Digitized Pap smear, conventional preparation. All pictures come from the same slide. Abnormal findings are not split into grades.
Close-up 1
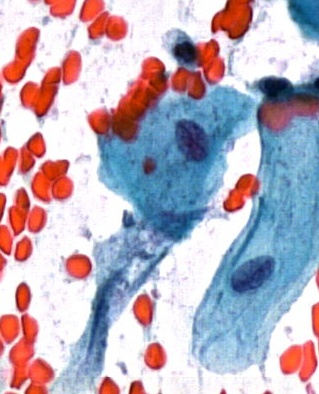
Interpretation: abnormal cells (epithelial cell abnormality).
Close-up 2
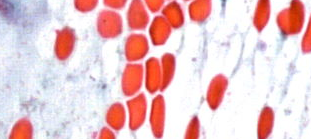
Interpretation: unsuitable for assessment.
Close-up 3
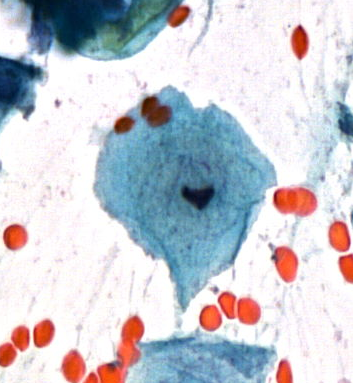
Classified as normal cells (NILM).
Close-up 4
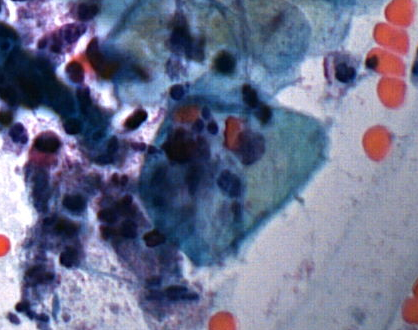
Interpretation: normal cells (NILM).